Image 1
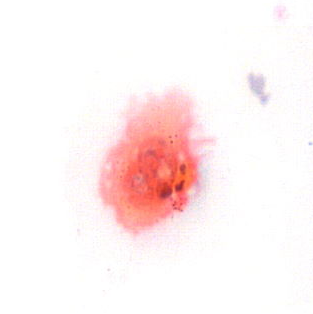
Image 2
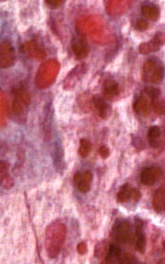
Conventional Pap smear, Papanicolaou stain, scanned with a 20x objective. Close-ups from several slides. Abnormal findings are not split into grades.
Image 1: abnormal epithelial cells
Image 2: unsuitable for assessment